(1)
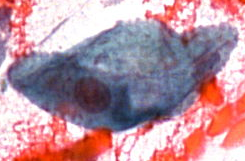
Digitized Pap smear, conventional preparation.
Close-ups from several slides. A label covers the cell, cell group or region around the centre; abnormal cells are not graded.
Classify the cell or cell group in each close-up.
Seen here: normal cells (NILM).
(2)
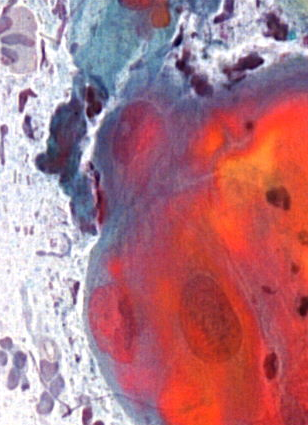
Epithelial cell abnormality.
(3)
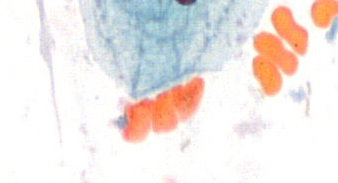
Not suitable for evaluation.
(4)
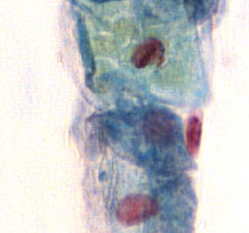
Interpretation: normal cells (NILM).
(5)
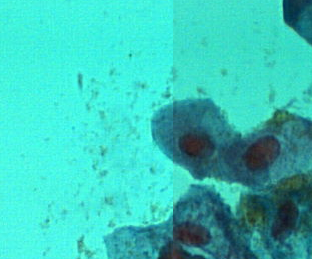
Interpretation: epithelial cell abnormality.
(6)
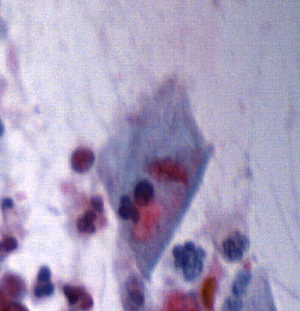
Read as not suitable for evaluation.
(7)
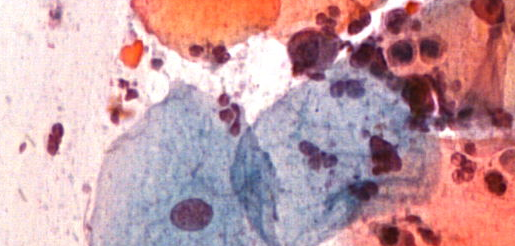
Read as normal cells (NILM).
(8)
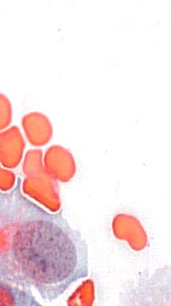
Seen here: epithelial cell abnormality.